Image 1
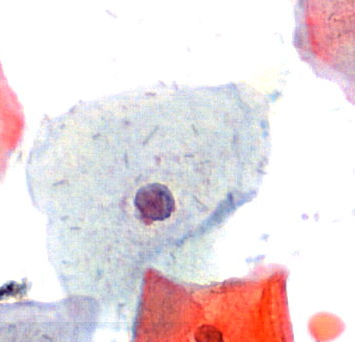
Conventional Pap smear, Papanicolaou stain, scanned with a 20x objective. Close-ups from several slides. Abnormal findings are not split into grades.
Screening result: no epithelial abnormality (NILM)
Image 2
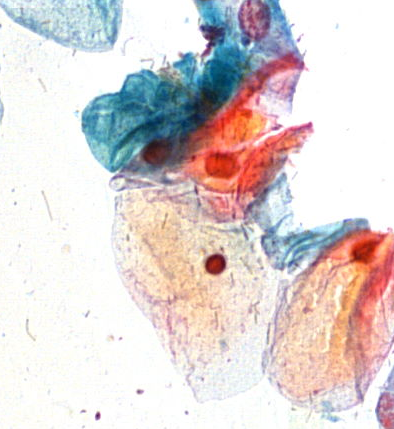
Screening result: no epithelial abnormality (NILM)
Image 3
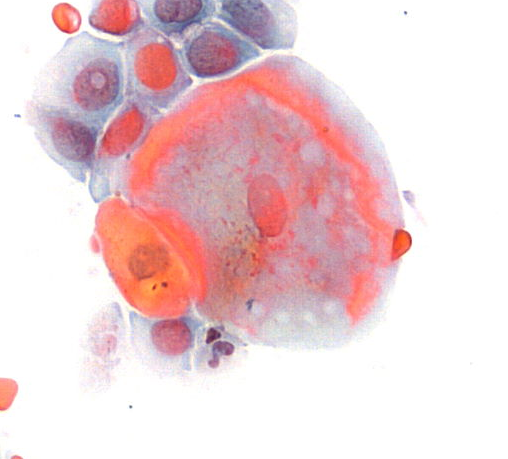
Screening result: abnormal cells (epithelial cell abnormality)
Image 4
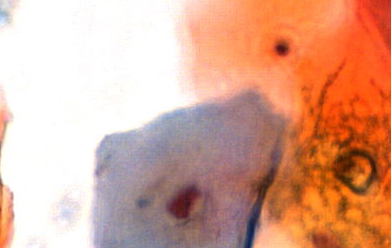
Screening result: no epithelial abnormality (NILM)
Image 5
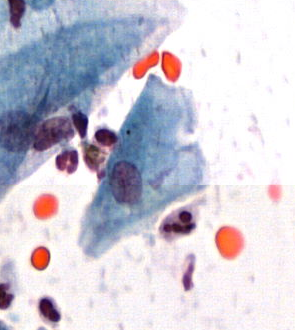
Screening result: no epithelial abnormality (NILM)